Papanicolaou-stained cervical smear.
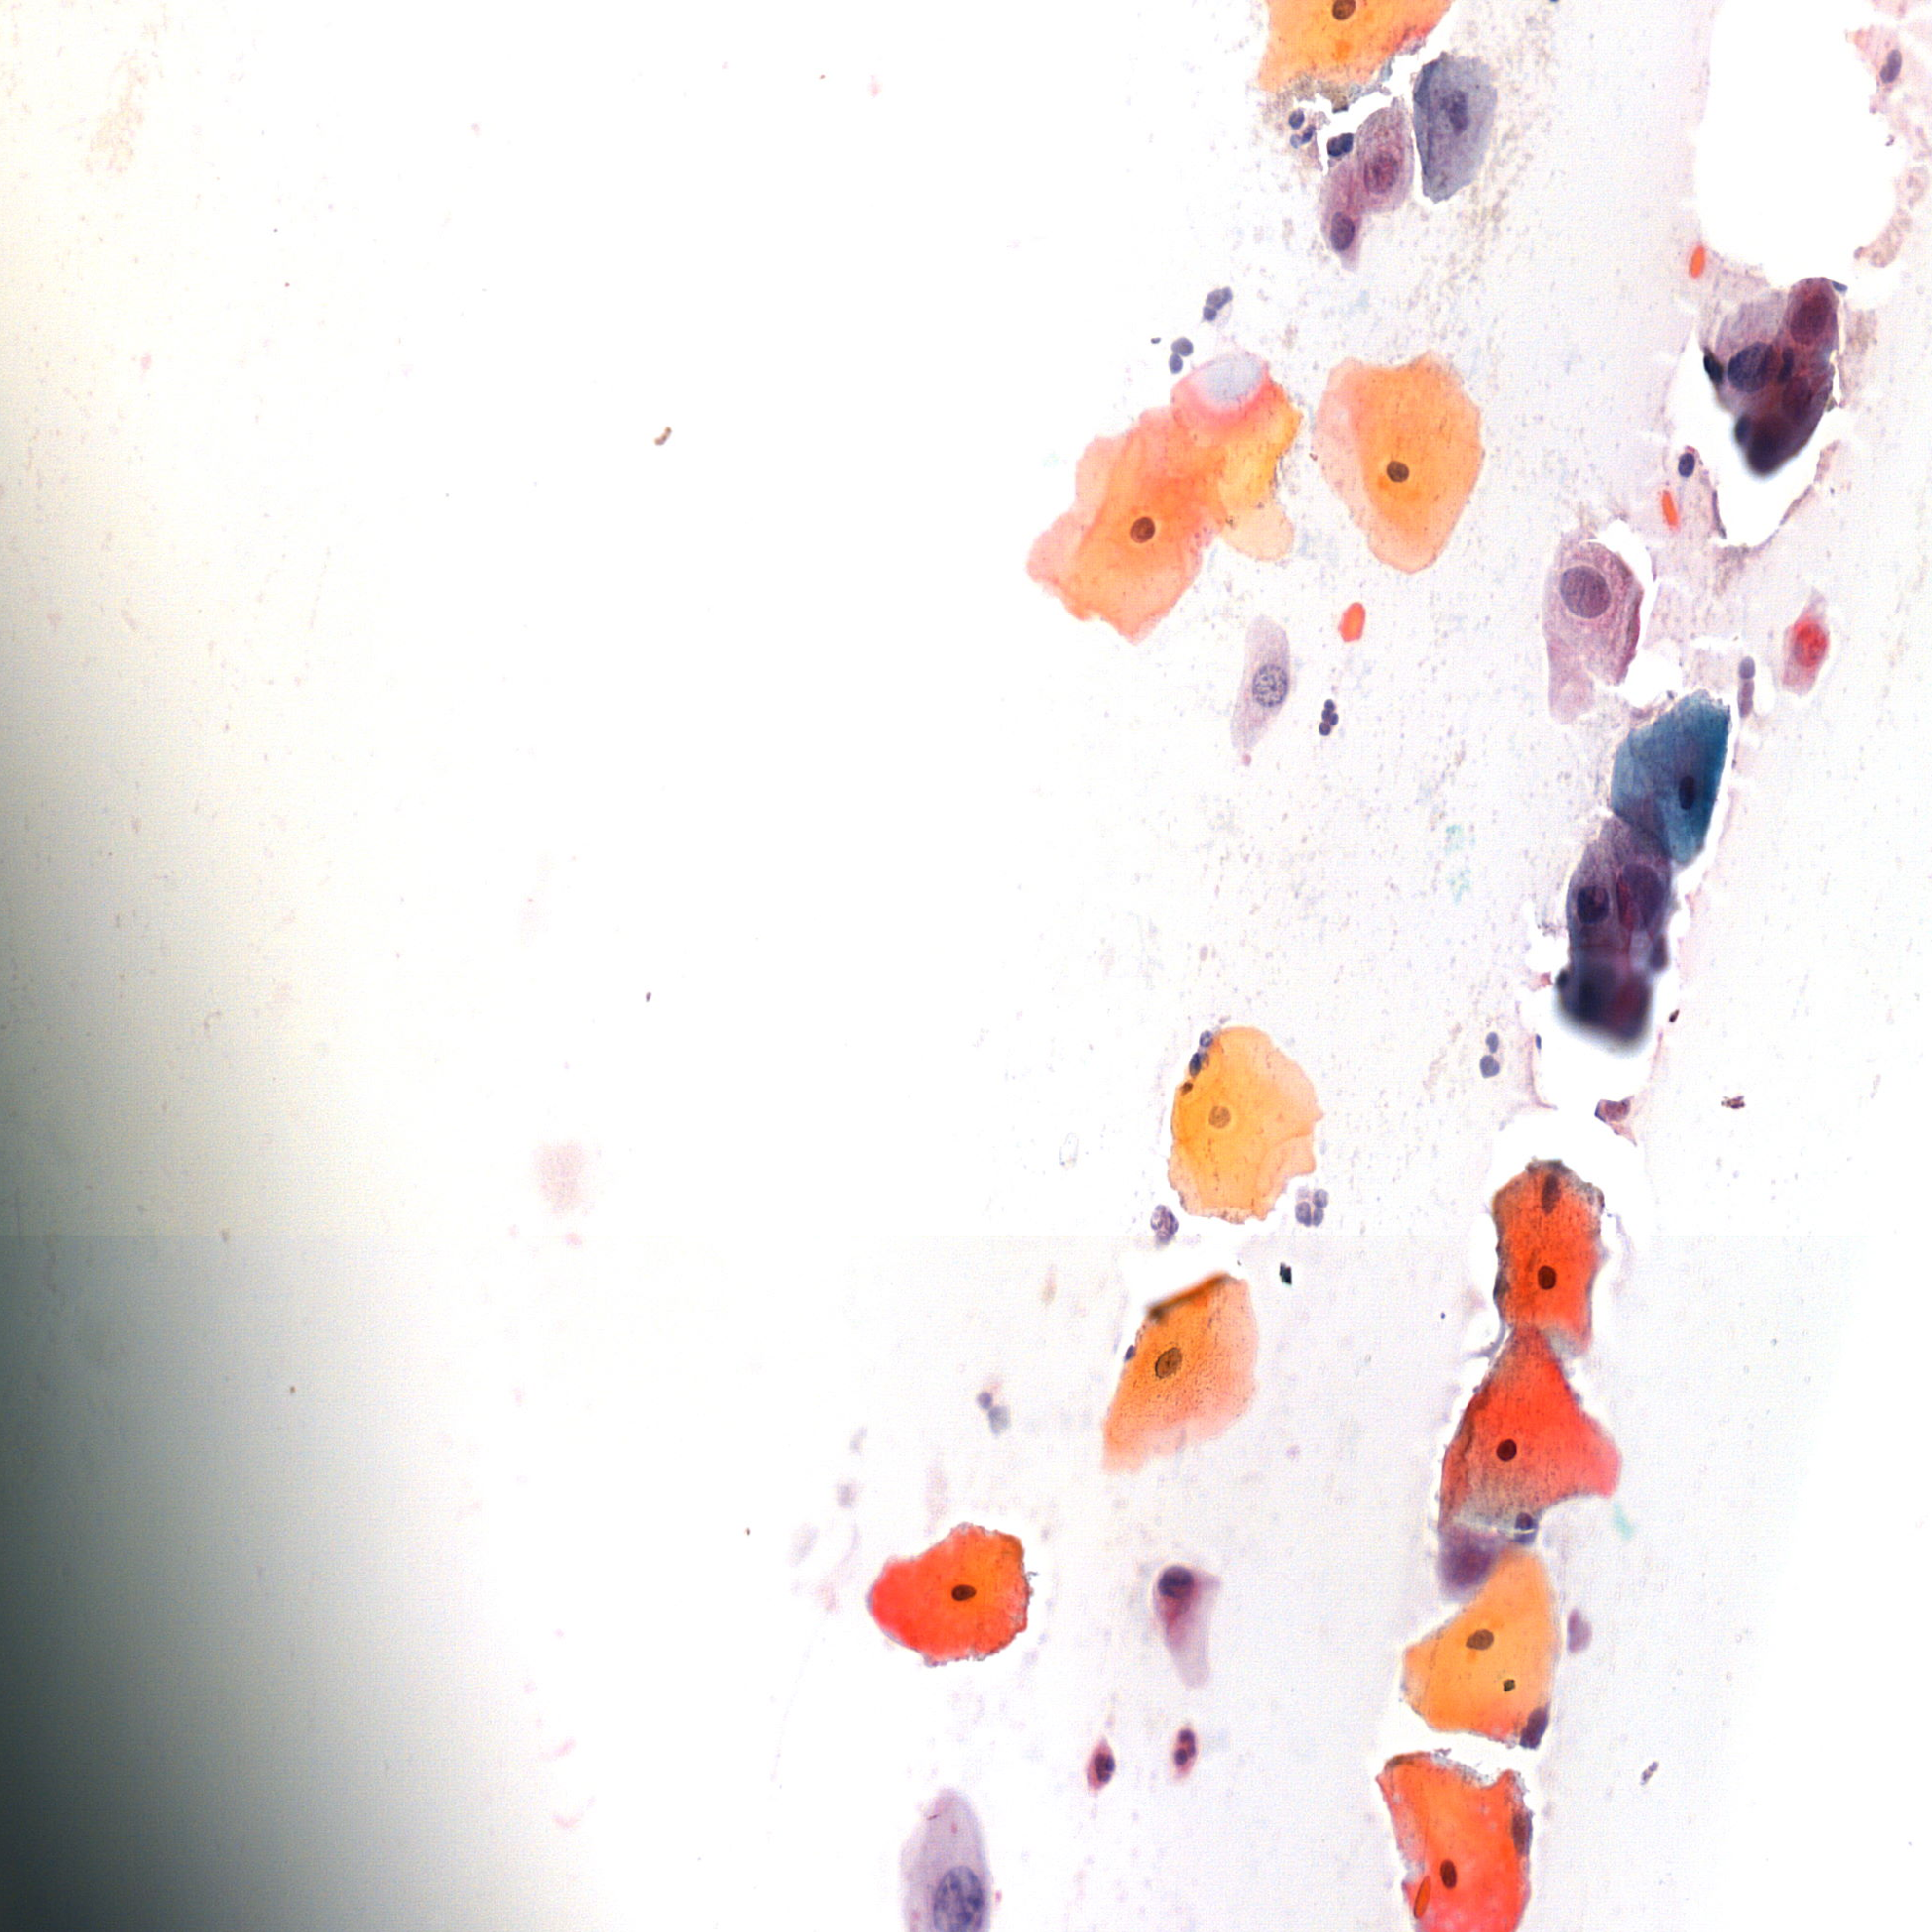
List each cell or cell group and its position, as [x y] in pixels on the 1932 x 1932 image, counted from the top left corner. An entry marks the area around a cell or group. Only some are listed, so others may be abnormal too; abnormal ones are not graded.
- [1331 29]: normal, NILM
- [1408 460]: normal, NILM
- [1592 612]: abnormal epithelial cells
- [1244 1113]: normal, NILM
- [1189 1360]: normal, NILM
- [951 1597]: normal, NILM
- [1488 1643]: normal, NILM
- [1463 1838]: normal, NILM